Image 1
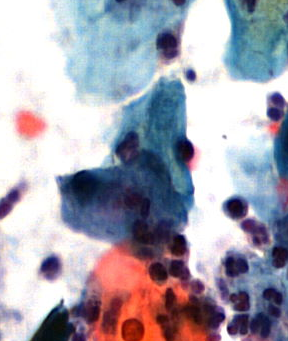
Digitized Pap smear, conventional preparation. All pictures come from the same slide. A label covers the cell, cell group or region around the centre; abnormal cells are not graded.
Interpretation: normal, NILM.
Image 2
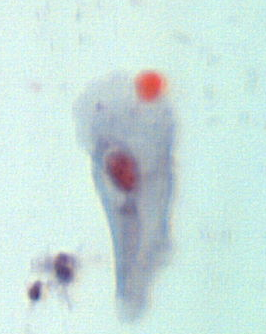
Normal, NILM.